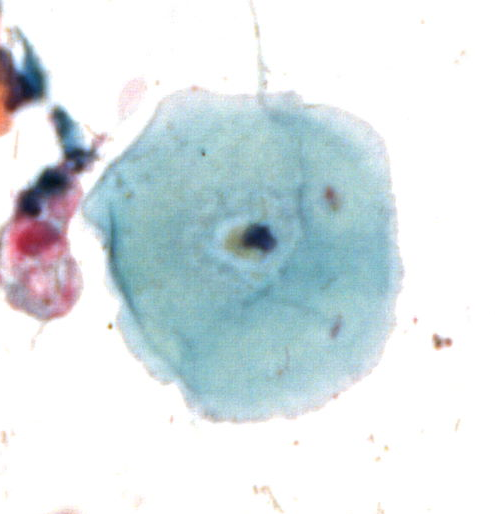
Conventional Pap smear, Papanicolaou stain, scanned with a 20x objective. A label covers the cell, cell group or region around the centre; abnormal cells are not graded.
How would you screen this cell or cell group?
Interpretation: normal, NILM.